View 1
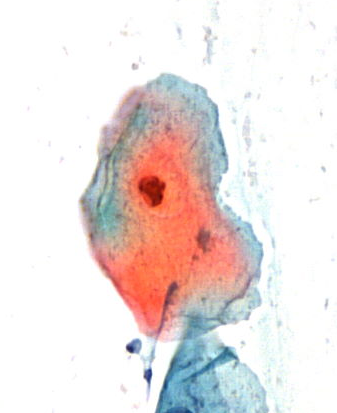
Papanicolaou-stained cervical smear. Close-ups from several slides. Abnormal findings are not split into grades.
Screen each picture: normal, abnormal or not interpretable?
No epithelial abnormality (NILM).
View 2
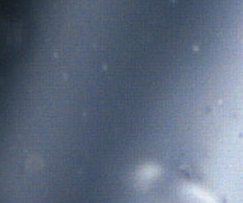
Seen here: not interpretable.